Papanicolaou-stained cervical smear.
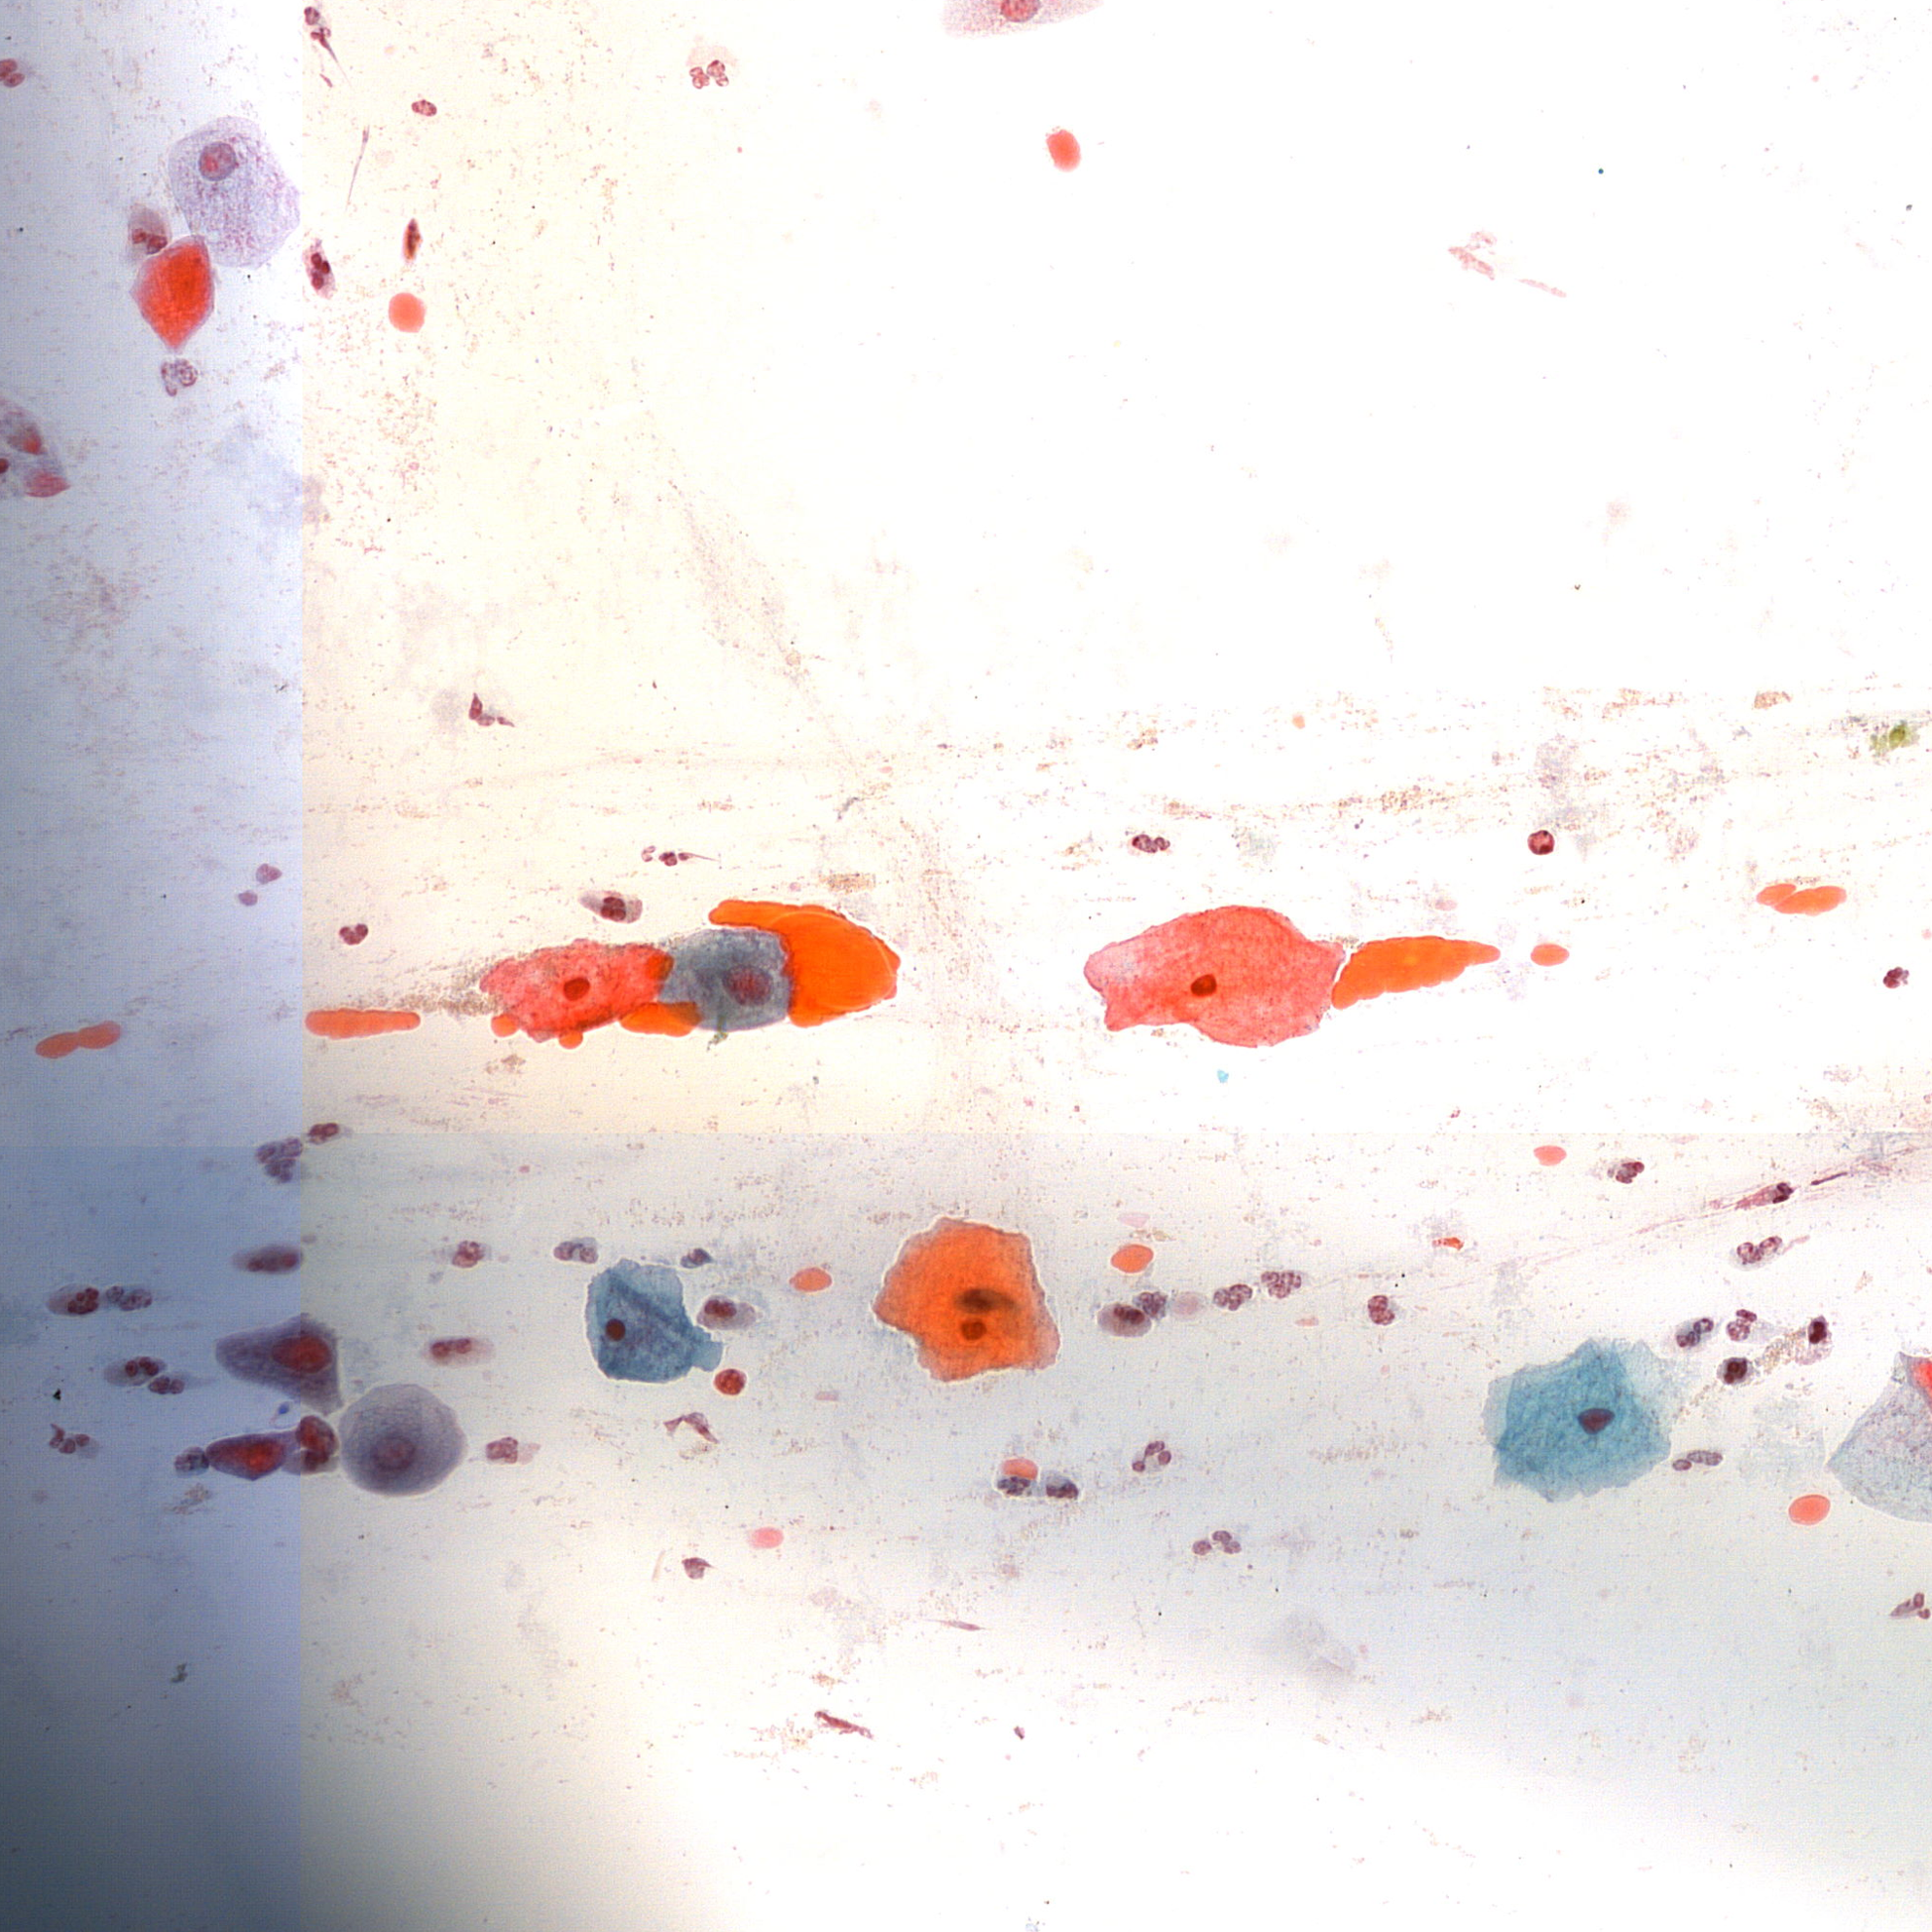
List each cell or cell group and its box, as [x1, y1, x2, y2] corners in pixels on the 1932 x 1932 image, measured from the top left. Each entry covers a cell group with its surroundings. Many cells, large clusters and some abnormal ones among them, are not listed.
- [654, 823, 1002, 1105]: abnormal cells (epithelial cell abnormality)